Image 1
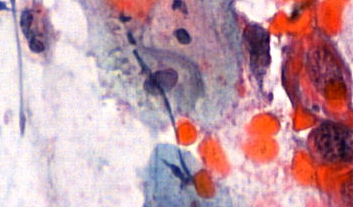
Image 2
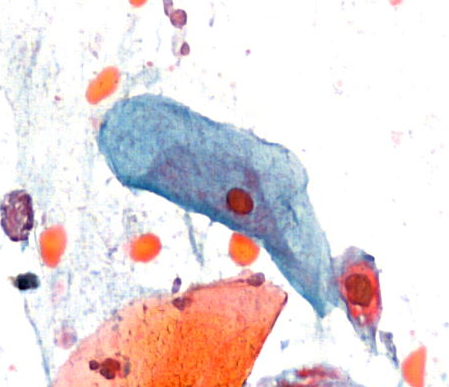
Conventional Pap smear, Papanicolaou stain, scanned with a 20x objective.
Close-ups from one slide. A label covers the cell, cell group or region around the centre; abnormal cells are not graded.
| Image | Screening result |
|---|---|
| 1 | normal, NILM |
| 2 | normal, NILM |